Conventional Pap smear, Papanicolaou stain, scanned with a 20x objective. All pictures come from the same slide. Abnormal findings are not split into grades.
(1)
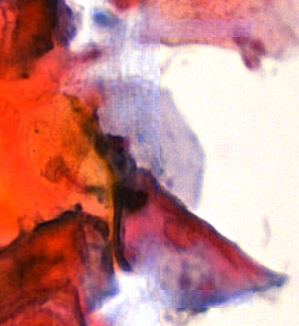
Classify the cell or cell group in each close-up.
Unsuitable for assessment.
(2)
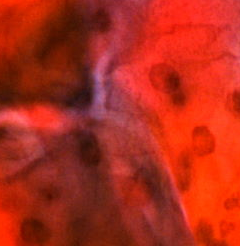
Classified as unsuitable for assessment.
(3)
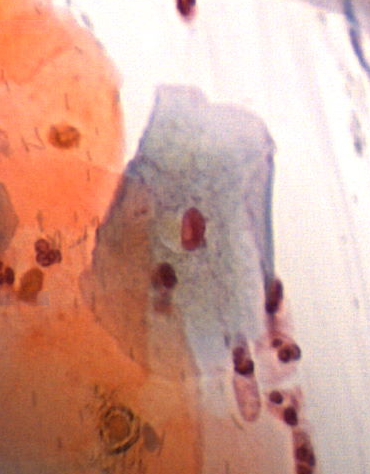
Normal cells (NILM).
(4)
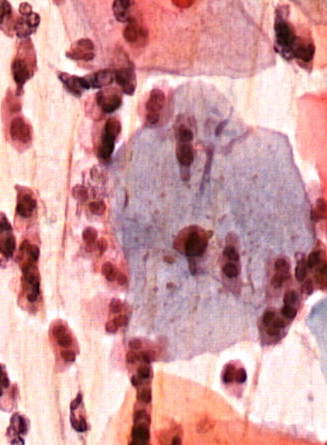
Interpretation: normal cells (NILM).